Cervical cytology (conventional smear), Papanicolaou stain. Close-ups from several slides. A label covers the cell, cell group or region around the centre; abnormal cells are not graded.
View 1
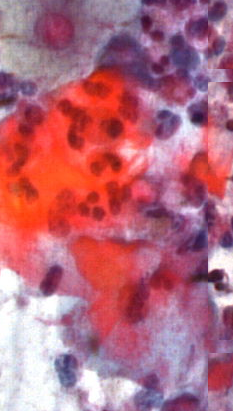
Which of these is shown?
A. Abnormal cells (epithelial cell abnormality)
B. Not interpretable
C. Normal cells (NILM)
B. Not interpretable
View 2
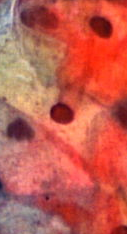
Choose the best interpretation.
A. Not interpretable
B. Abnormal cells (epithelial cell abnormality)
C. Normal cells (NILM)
C. Normal cells (NILM)
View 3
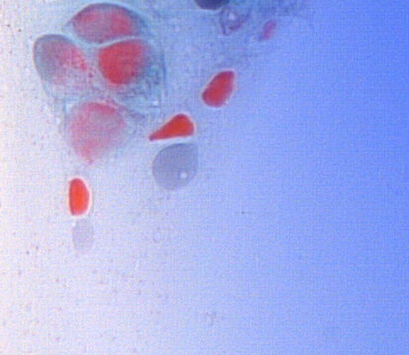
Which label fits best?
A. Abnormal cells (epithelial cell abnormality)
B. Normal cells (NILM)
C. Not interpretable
B. Normal cells (NILM)